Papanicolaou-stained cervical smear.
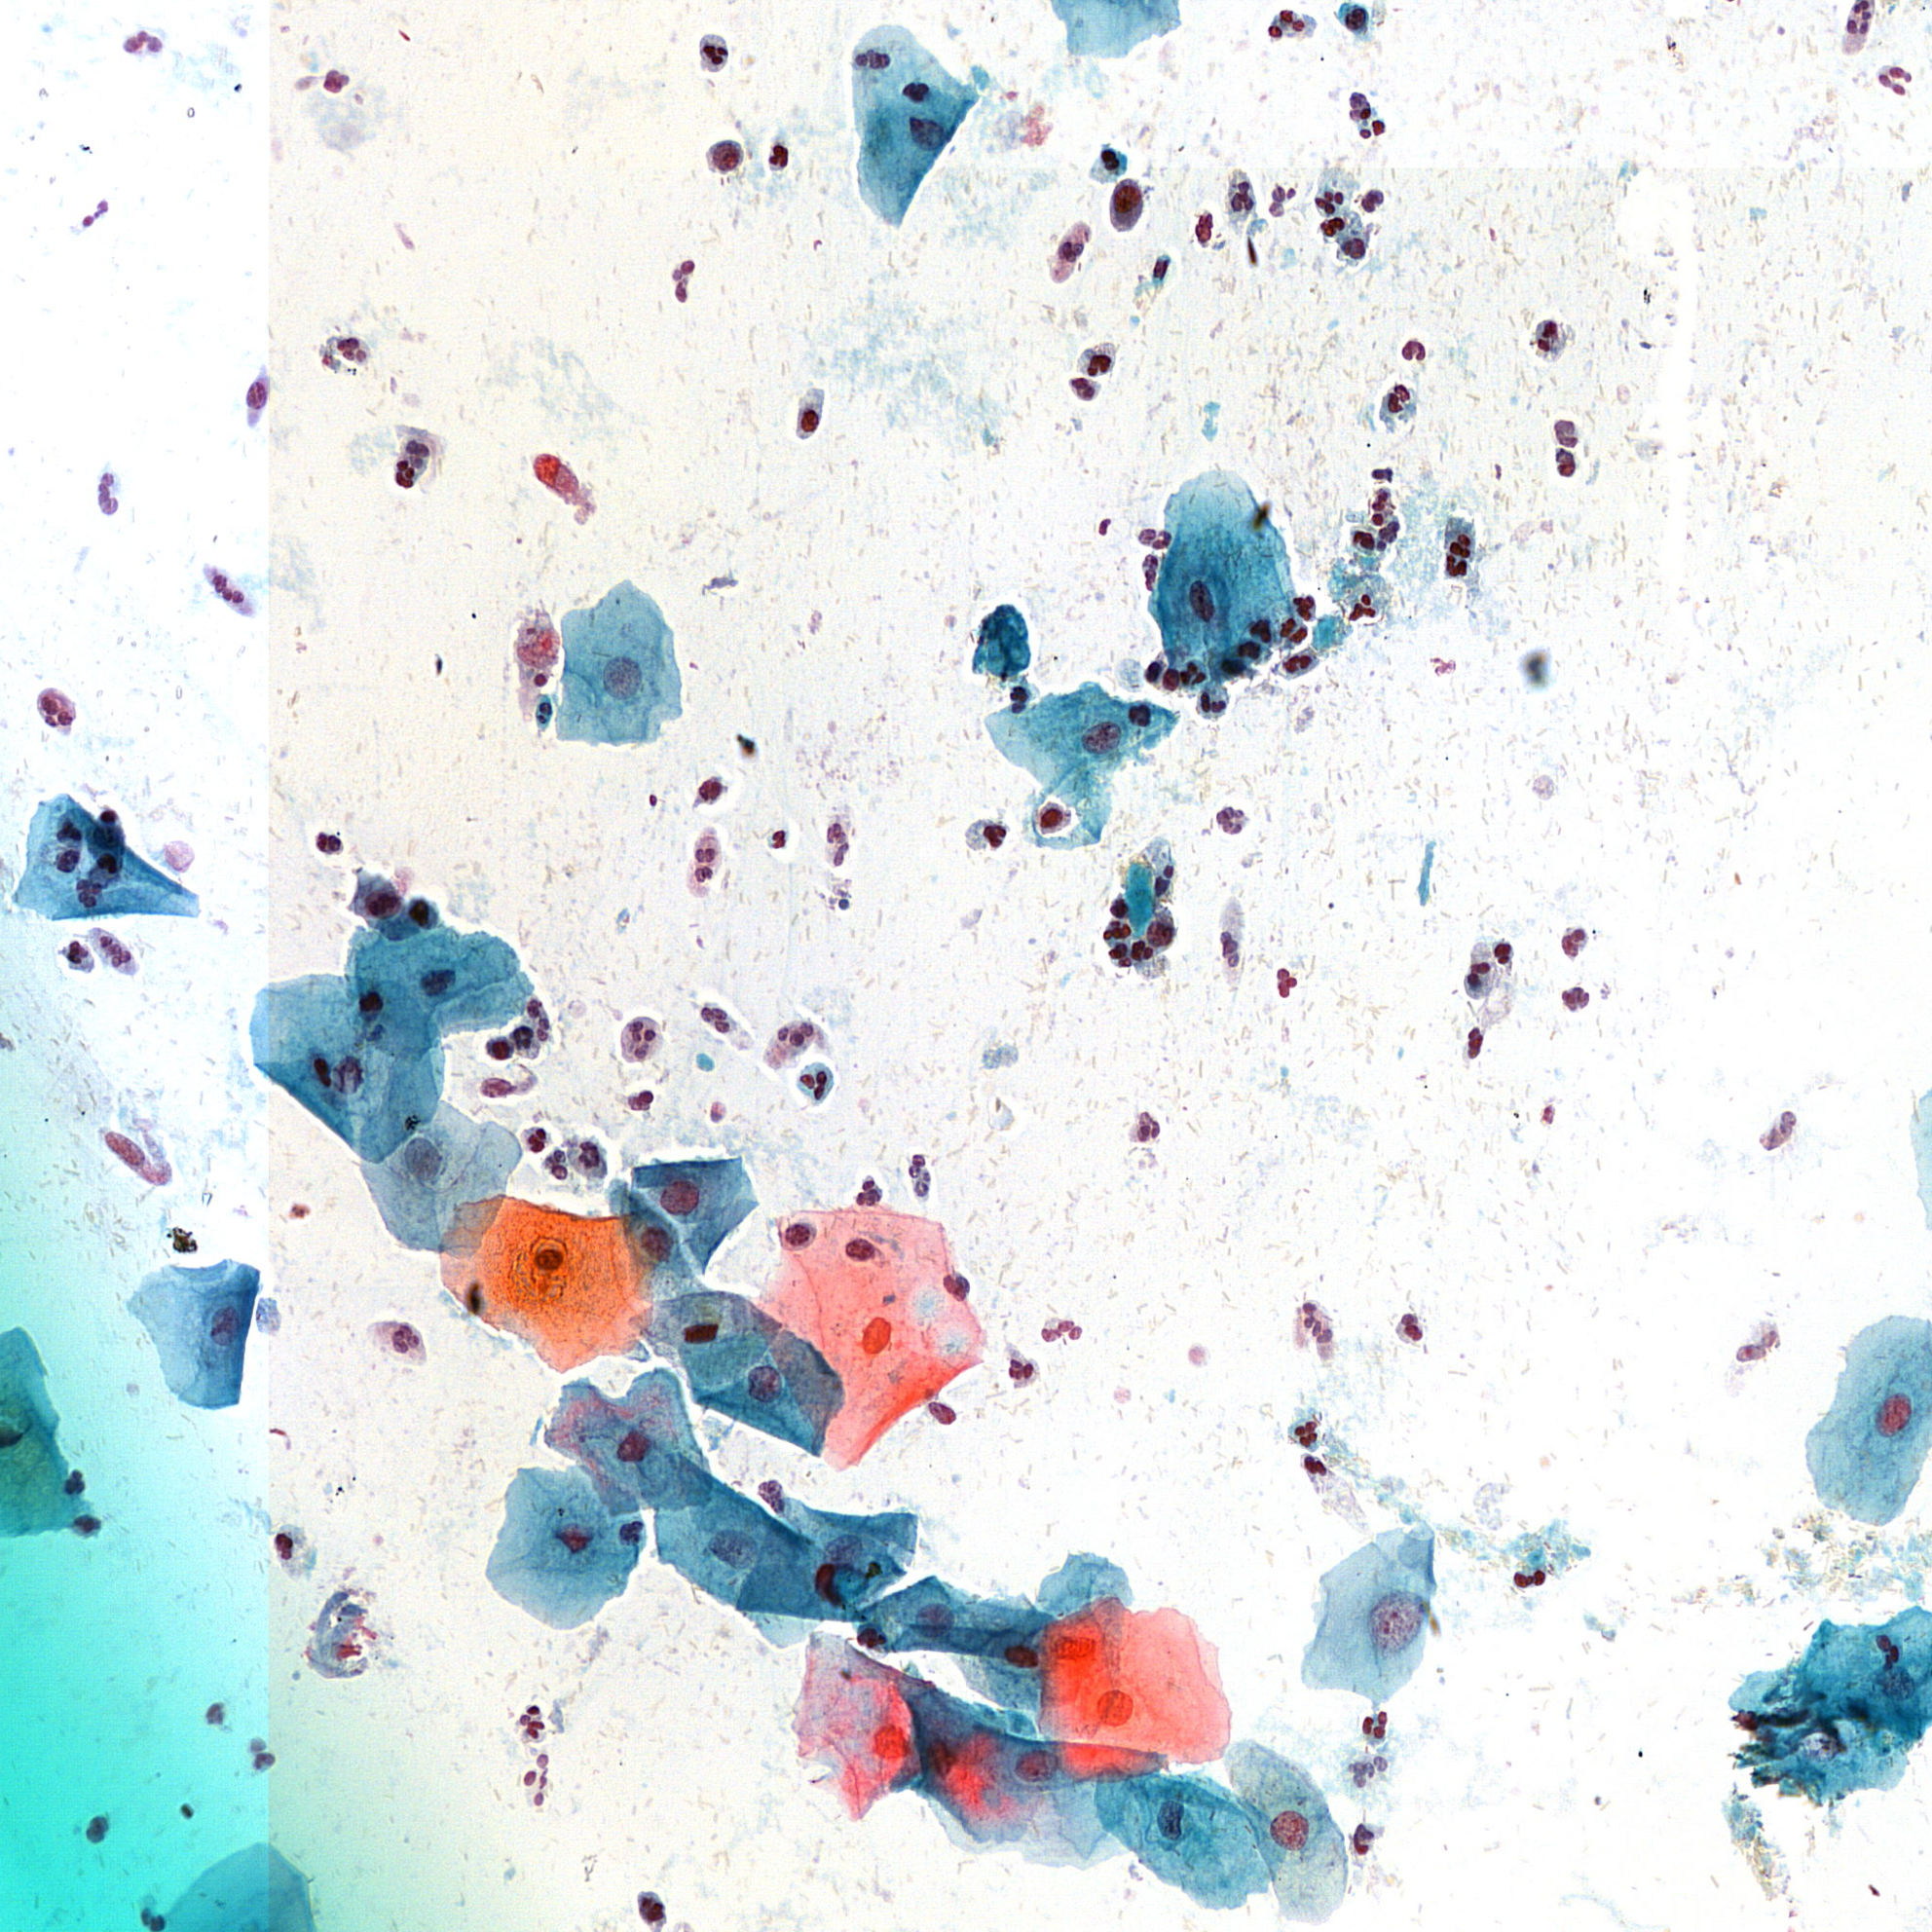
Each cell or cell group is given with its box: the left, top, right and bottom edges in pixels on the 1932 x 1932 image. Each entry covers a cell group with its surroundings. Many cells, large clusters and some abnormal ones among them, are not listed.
1. Normal cells (NILM): left=762, top=0, right=1051, bottom=302
2. Normal cells (NILM): left=898, top=593, right=1235, bottom=920
3. Normal cells (NILM): left=591, top=1099, right=1074, bottom=1538
4. Abnormal epithelial cells: left=1217, top=1439, right=1525, bottom=1788